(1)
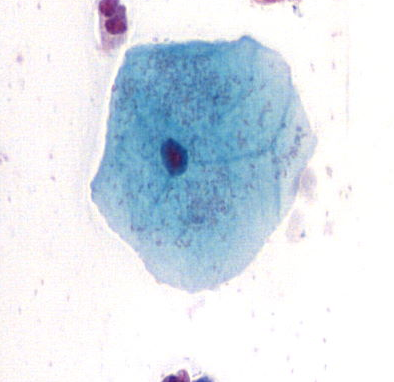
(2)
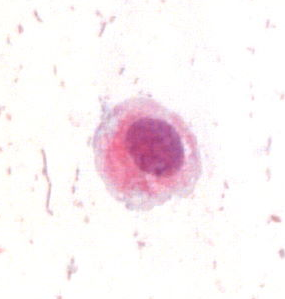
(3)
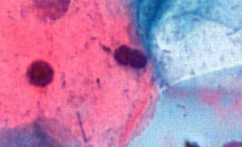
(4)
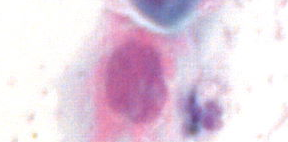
Digitized Pap smear, conventional preparation.
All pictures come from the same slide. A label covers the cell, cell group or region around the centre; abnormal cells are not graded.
Image 1: no epithelial abnormality (NILM)
Image 2: abnormal epithelial cells
Image 3: no epithelial abnormality (NILM)
Image 4: abnormal epithelial cells